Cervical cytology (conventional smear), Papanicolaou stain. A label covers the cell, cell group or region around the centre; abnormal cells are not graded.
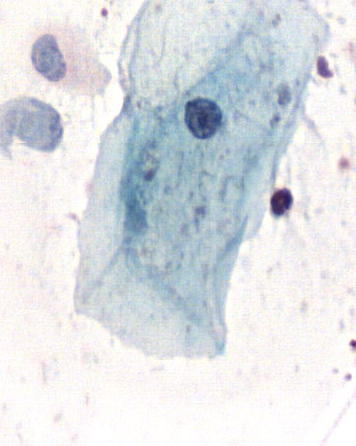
{"screening_result": "normal cells (NILM)"}